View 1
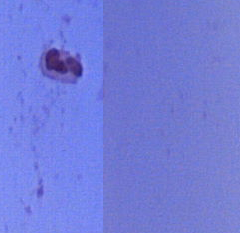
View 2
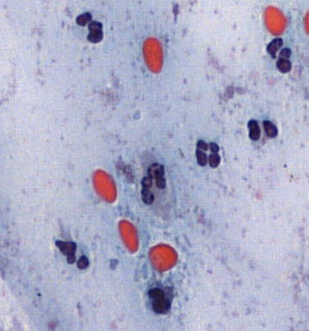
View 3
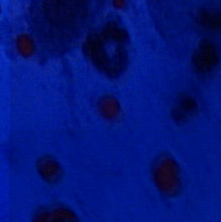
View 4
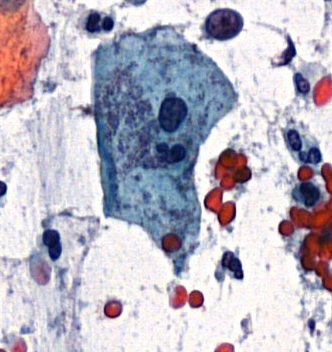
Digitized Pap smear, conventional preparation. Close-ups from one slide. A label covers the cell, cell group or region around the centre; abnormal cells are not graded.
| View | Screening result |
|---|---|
| 1 | not interpretable |
| 2 | not interpretable |
| 3 | not interpretable |
| 4 | negative for intraepithelial lesion or malignancy (NILM) |